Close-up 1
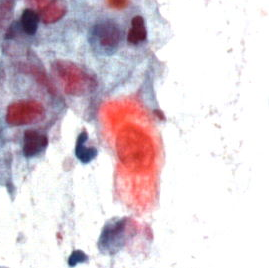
Conventional Pap smear, Papanicolaou stain, scanned with a 20x objective.
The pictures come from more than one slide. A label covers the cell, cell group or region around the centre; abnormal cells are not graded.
Interpretation: not interpretable.
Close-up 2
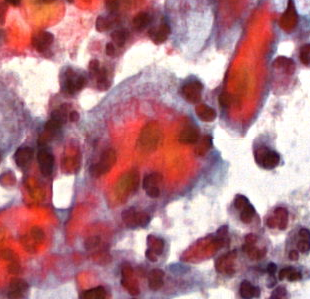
Seen here: epithelial cell abnormality.
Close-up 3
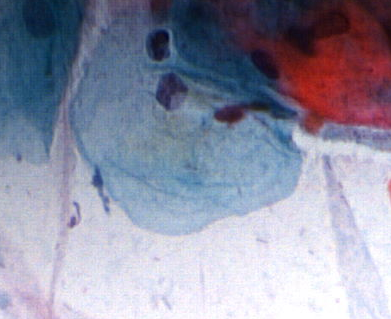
Interpretation: normal cells (NILM).
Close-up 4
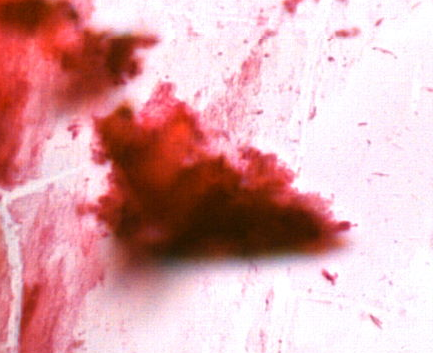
Not interpretable.
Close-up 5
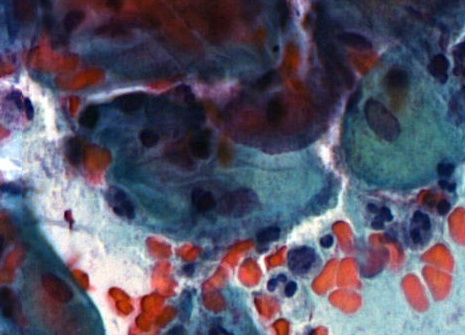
Classified as epithelial cell abnormality.
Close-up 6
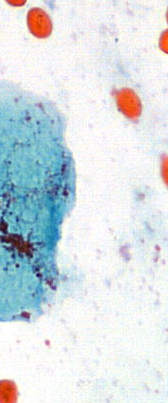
Interpretation: not interpretable.